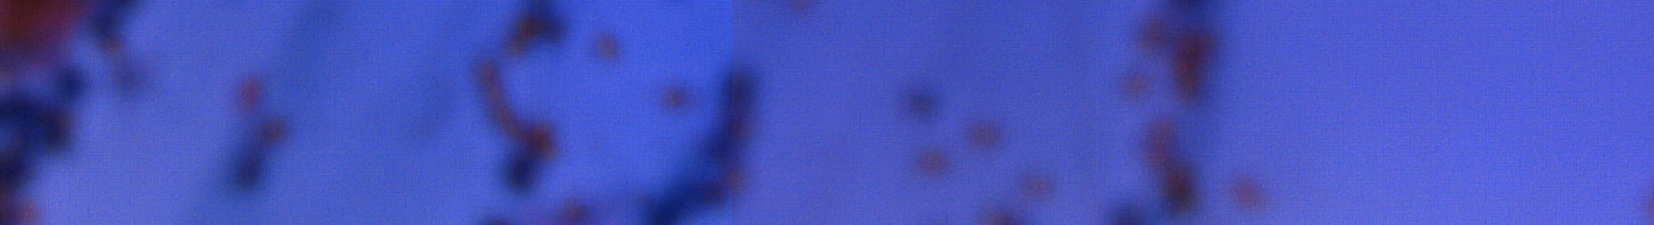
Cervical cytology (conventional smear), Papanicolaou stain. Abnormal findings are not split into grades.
{"screening_result": "not interpretable"}